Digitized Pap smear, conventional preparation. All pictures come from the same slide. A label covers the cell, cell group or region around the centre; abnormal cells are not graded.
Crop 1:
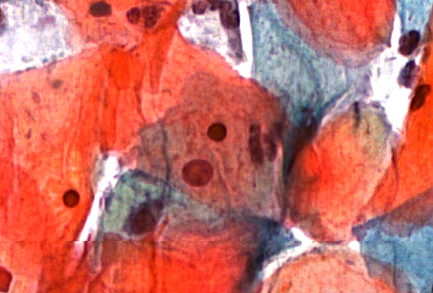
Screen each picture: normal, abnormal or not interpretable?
Seen here: normal cells (NILM).
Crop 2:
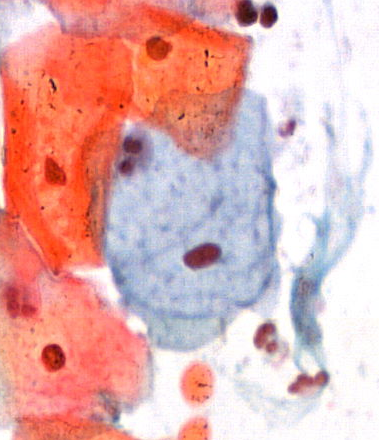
Seen here: normal cells (NILM).
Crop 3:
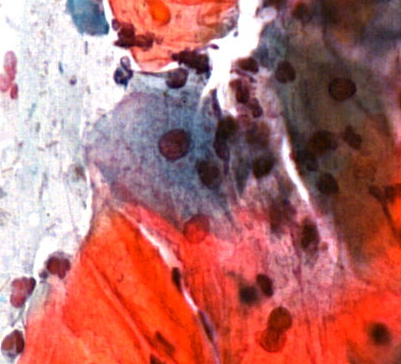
Interpretation: normal cells (NILM).
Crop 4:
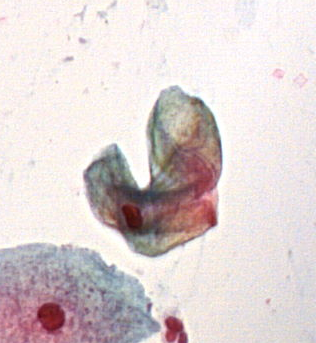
Classified as normal cells (NILM).
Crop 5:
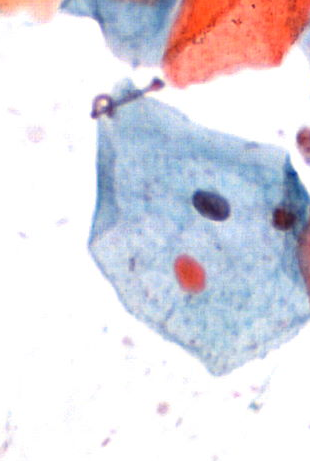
Classified as normal cells (NILM).
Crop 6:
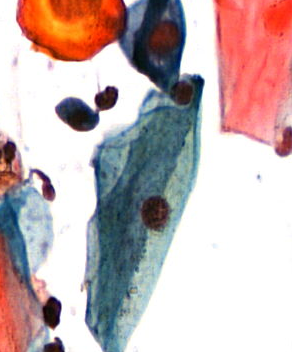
Interpretation: normal cells (NILM).